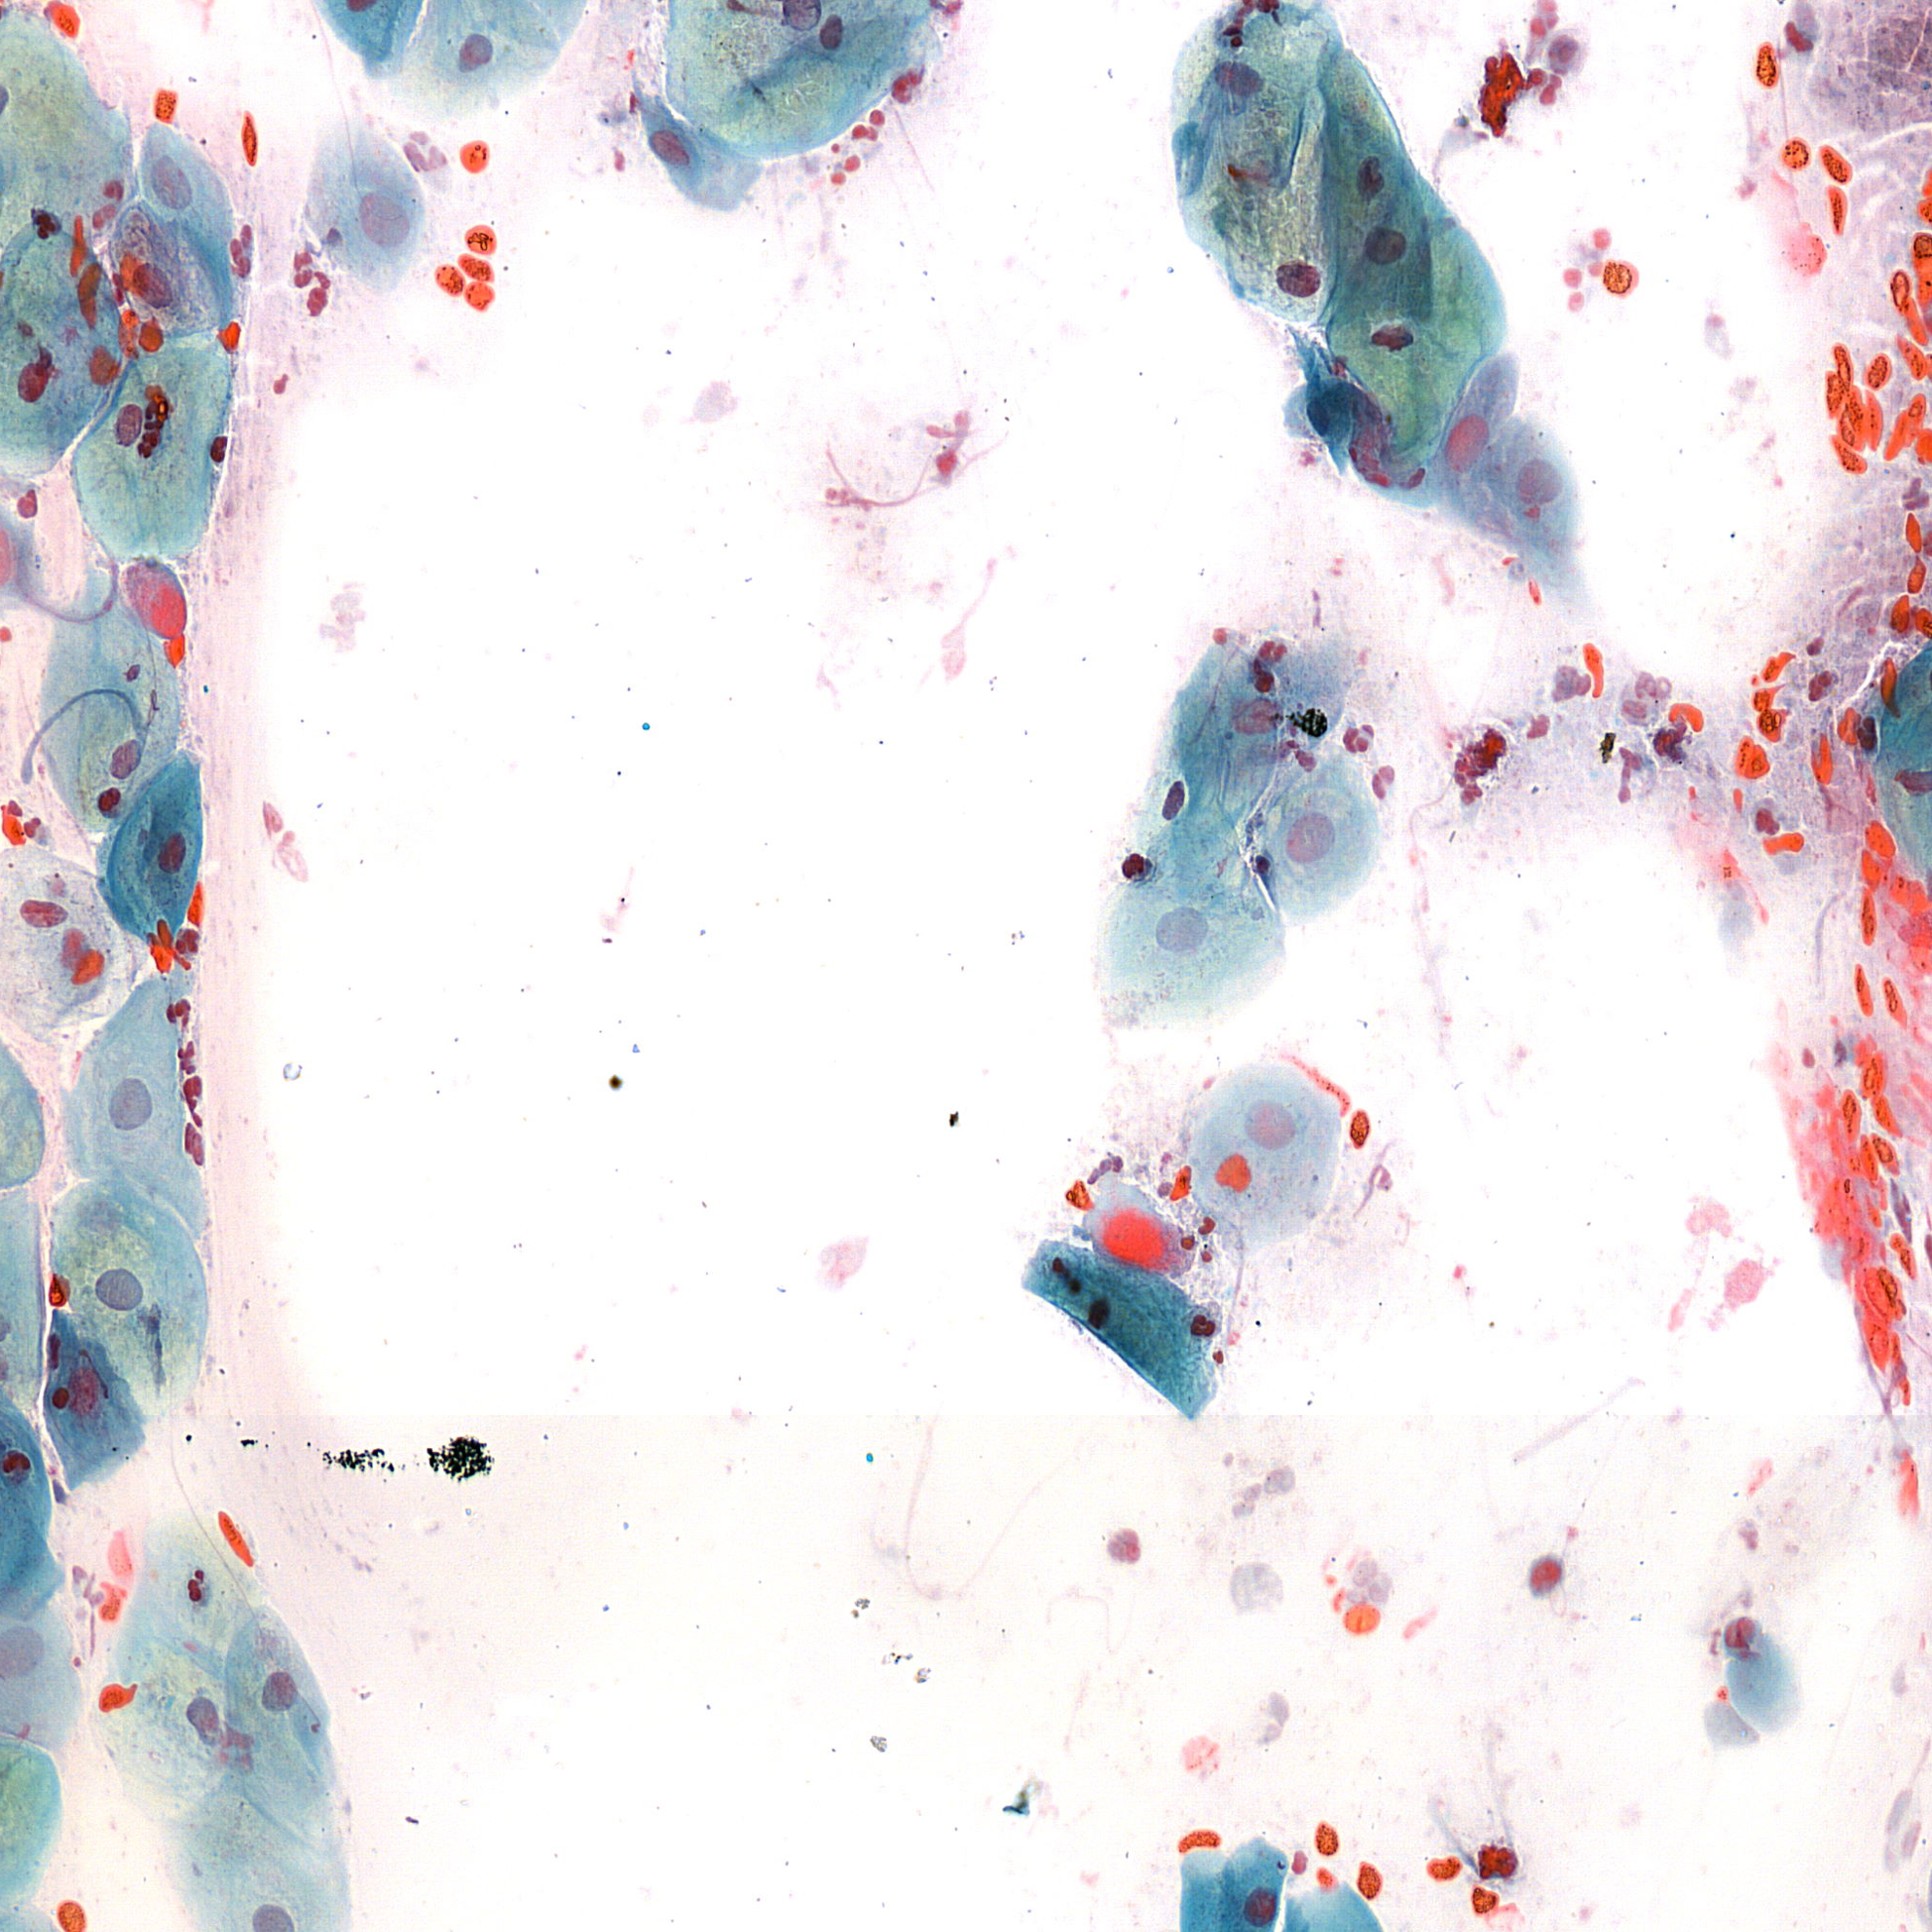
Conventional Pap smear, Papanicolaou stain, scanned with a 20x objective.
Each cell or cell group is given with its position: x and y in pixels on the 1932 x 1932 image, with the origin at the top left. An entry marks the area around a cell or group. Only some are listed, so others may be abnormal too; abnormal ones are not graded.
- x=187, y=417: no epithelial abnormality (NILM)
- x=172, y=1037: abnormal epithelial cells
- x=63, y=1392: abnormal epithelial cells
- x=303, y=1733: no epithelial abnormality (NILM)